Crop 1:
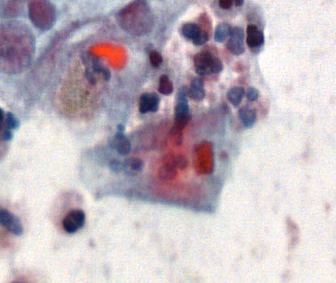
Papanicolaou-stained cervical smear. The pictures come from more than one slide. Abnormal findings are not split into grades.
Classified as unsuitable for assessment.
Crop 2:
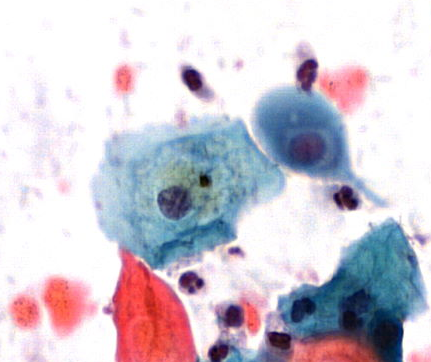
Normal cells (NILM).
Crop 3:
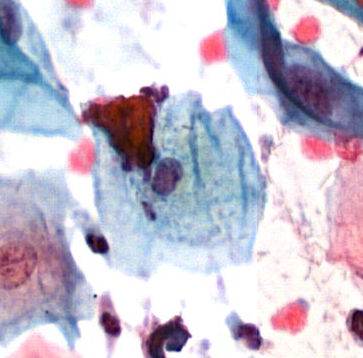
Normal cells (NILM).
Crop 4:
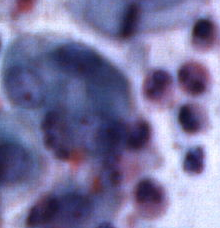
Read as unsuitable for assessment.
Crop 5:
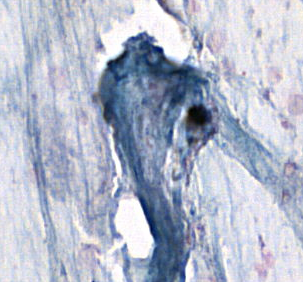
Interpretation: unsuitable for assessment.